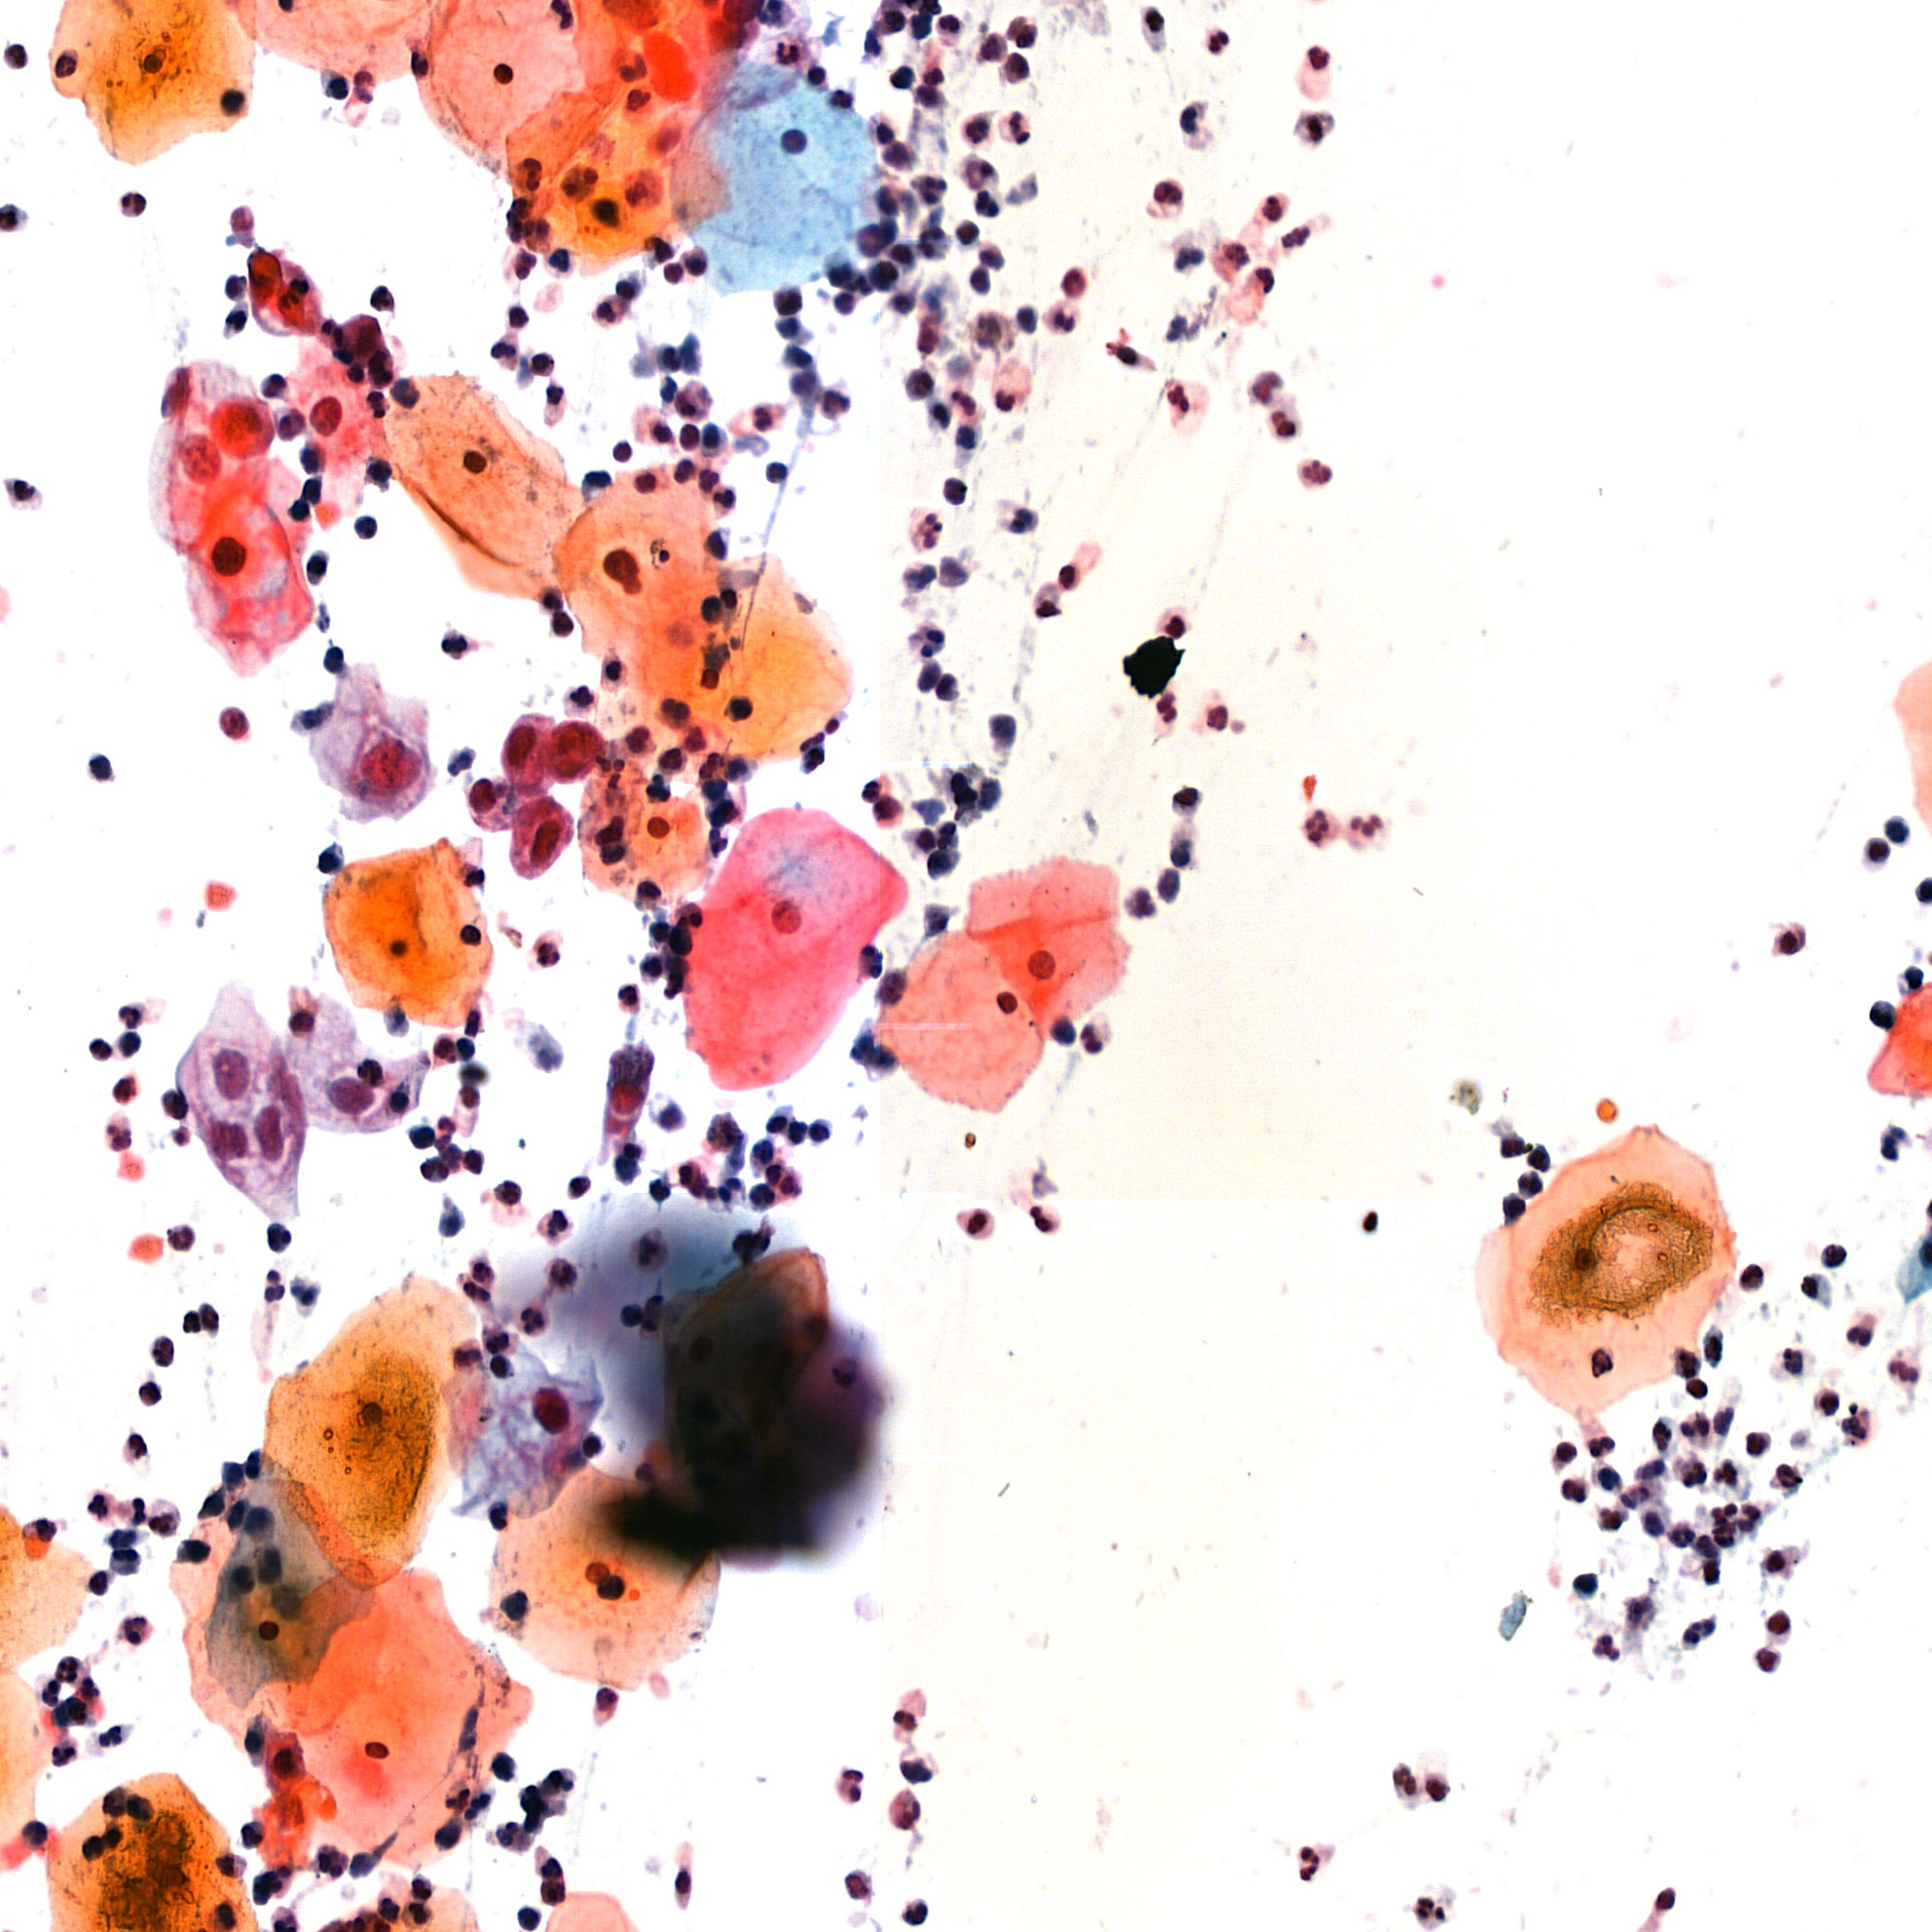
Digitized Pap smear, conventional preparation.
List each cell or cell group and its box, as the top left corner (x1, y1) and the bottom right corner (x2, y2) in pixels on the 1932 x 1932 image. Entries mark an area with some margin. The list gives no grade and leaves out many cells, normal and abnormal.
1. Abnormal cells (epithelial cell abnormality): x1=68, y1=333, x2=415, y2=757
2. Abnormal cells (epithelial cell abnormality): x1=210, y1=585, x2=526, y2=895
3. No epithelial abnormality (NILM): x1=792, y1=779, x2=1229, y2=1207